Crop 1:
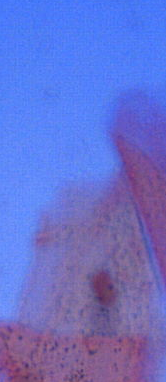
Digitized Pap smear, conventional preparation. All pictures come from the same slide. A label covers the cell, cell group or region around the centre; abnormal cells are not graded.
Screening result: not suitable for evaluation
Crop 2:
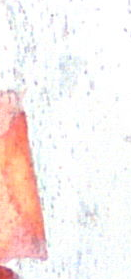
Screening result: not suitable for evaluation
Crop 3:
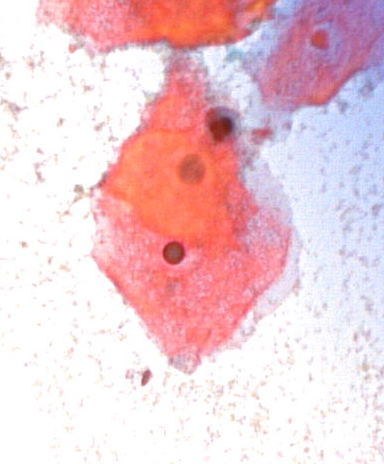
Screening result: no epithelial abnormality (NILM)
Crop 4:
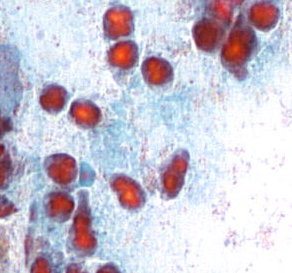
Screening result: not suitable for evaluation
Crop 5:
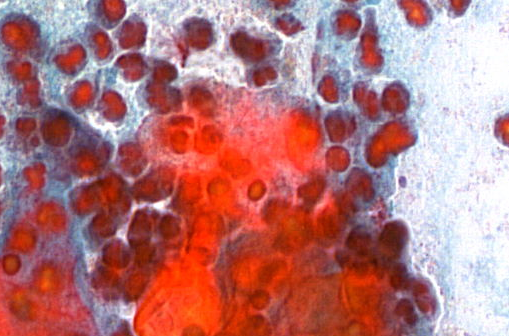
Screening result: not suitable for evaluation